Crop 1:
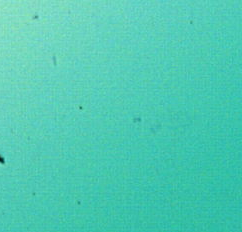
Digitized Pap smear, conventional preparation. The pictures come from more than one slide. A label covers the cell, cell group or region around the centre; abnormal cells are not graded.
Not interpretable.
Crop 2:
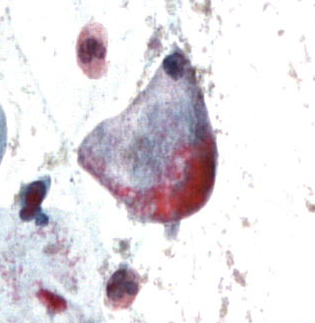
Seen here: not interpretable.
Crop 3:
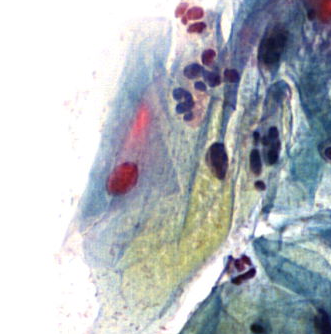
Seen here: no epithelial abnormality (NILM).
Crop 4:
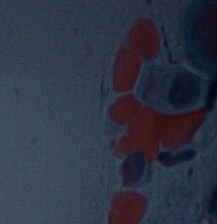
Interpretation: not interpretable.
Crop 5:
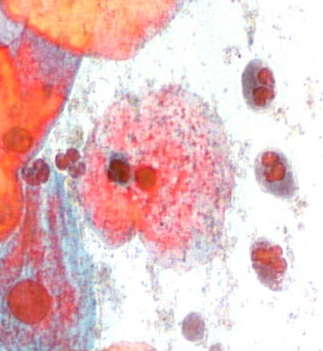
Seen here: no epithelial abnormality (NILM).